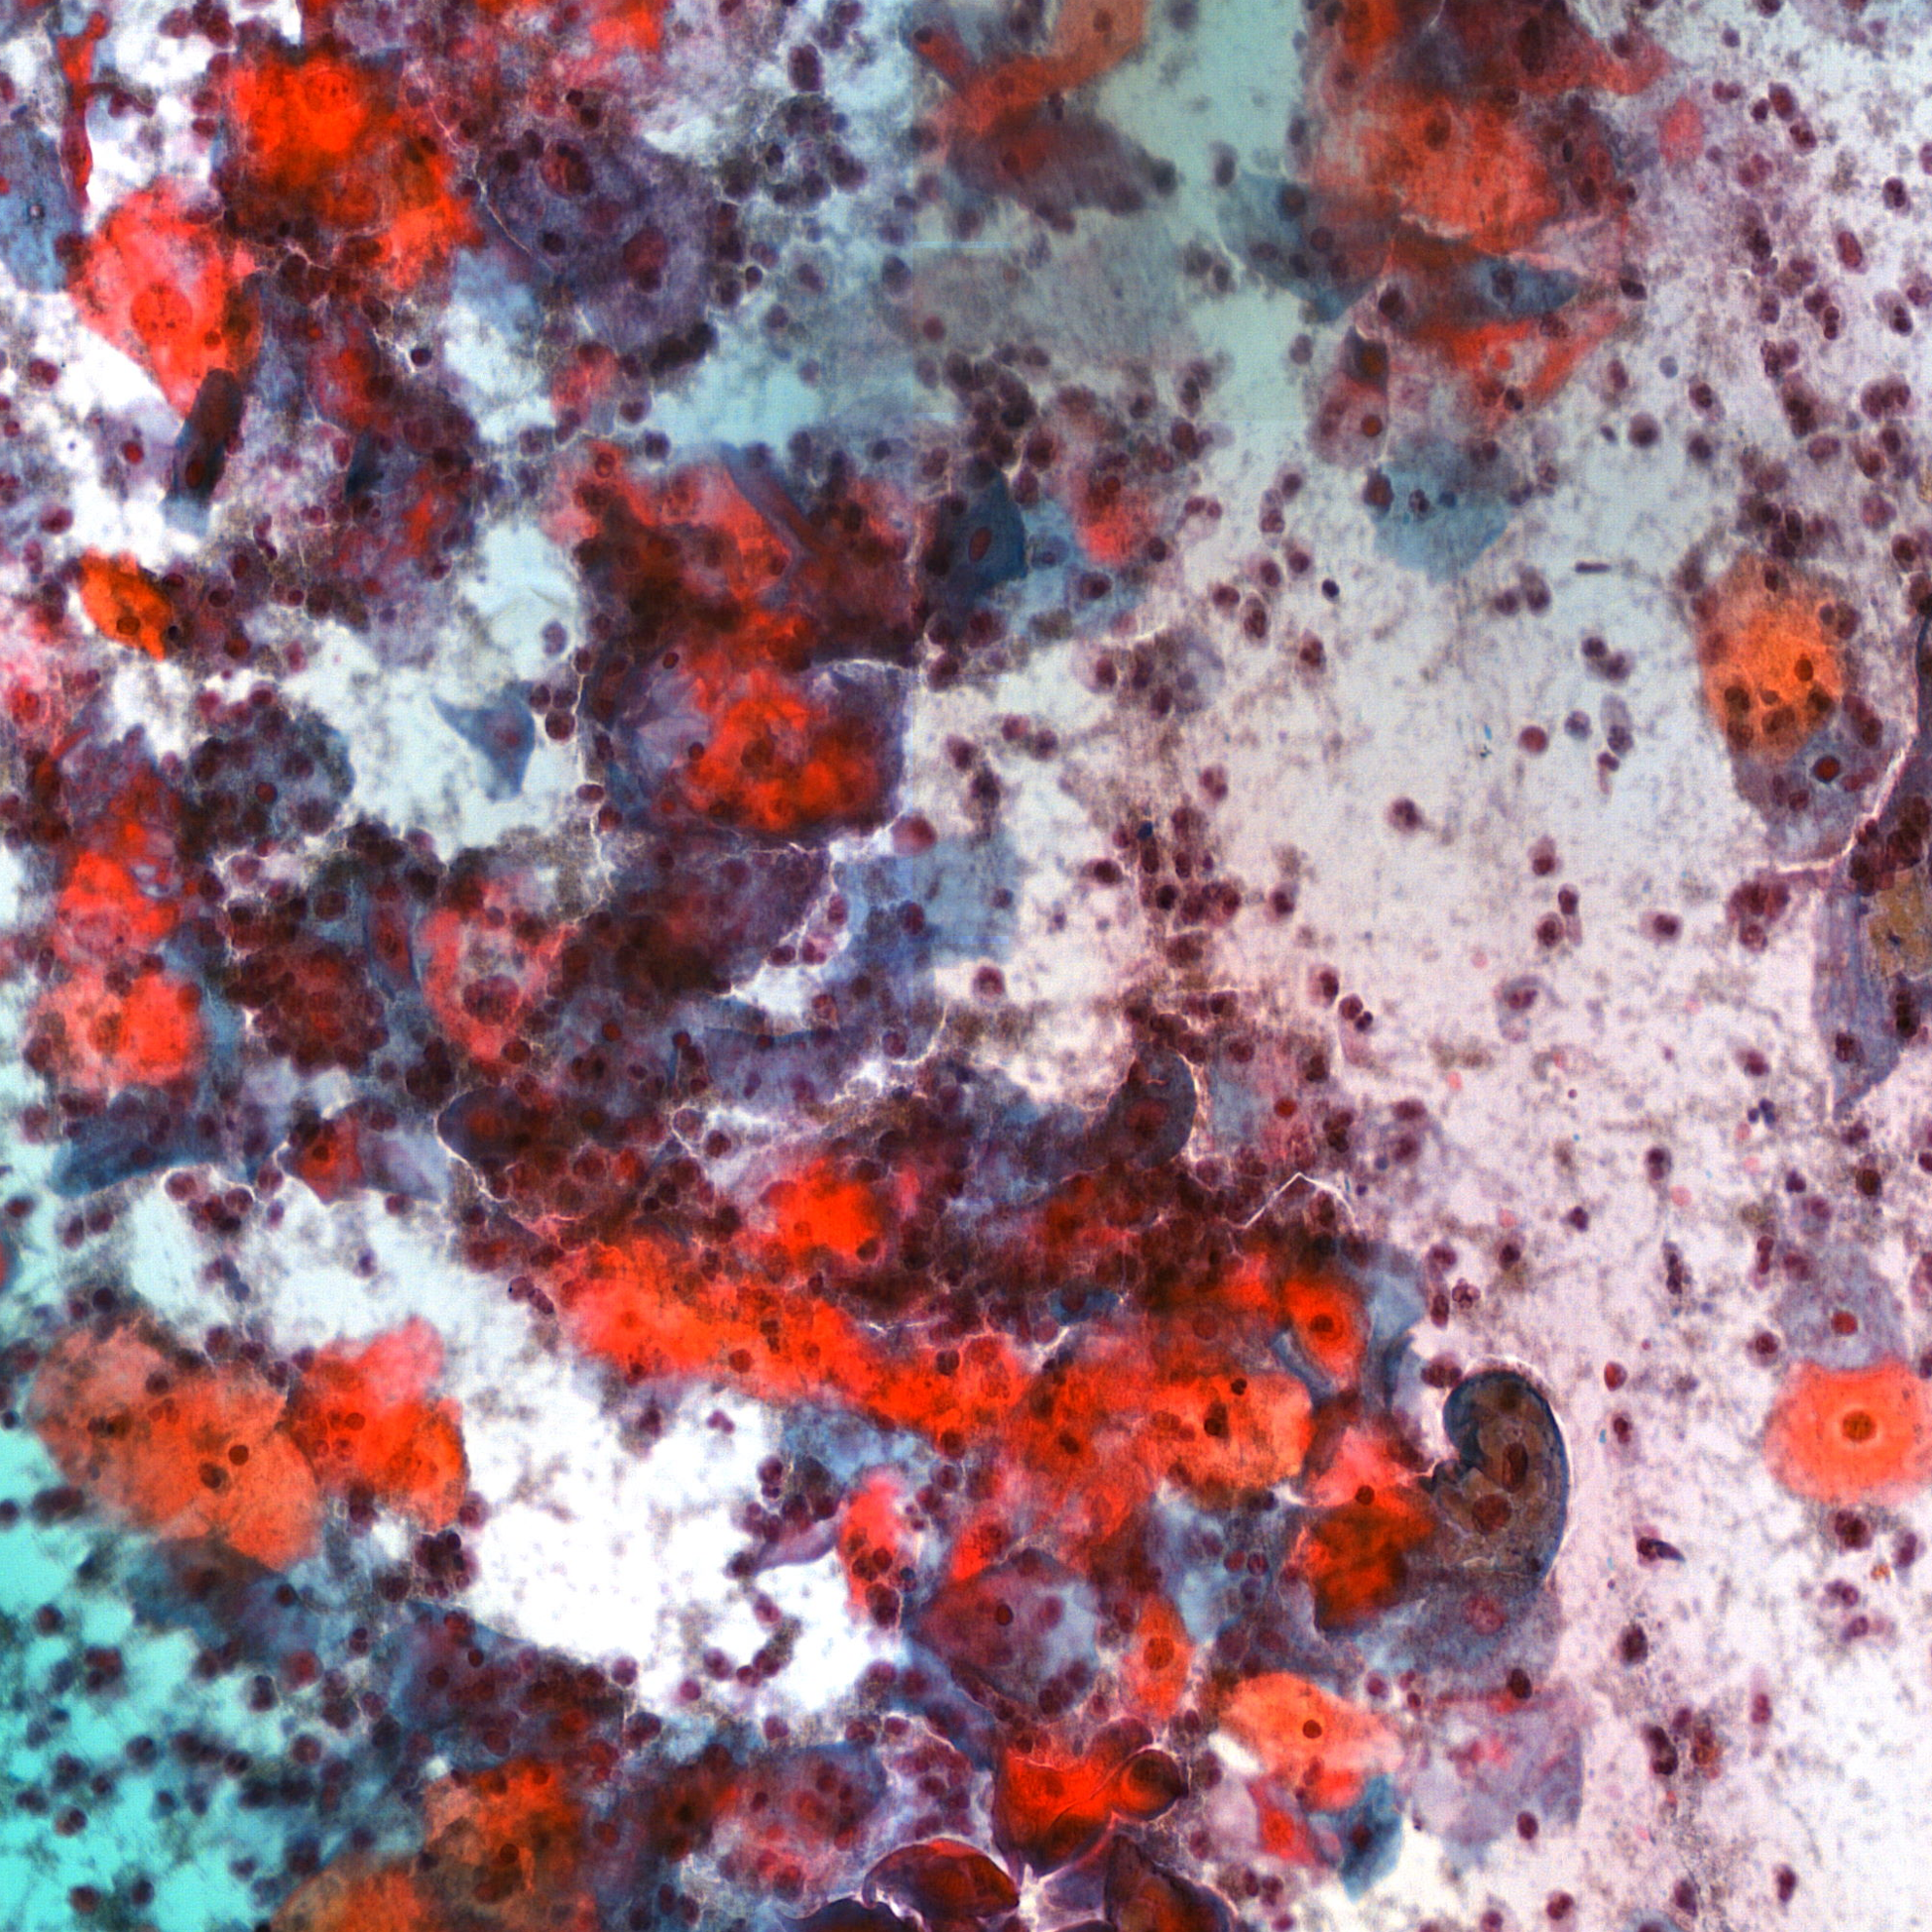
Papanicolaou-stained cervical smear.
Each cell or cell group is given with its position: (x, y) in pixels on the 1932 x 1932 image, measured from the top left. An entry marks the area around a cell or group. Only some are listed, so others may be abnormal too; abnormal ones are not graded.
Not interpretable at (1439, 508)
Not interpretable at (7, 531)
Not interpretable at (1050, 566)
Not interpretable at (1005, 637)
Not interpretable at (921, 905)
Not interpretable at (733, 906)
Normal, NILM at (143, 930)
Not interpretable at (1513, 1258)
Normal, NILM at (1851, 1432)
Normal, NILM at (1048, 1797)